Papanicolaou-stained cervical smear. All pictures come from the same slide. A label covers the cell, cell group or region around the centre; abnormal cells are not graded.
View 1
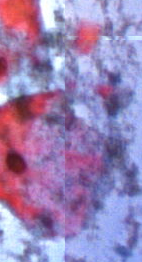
Screening result: not interpretable
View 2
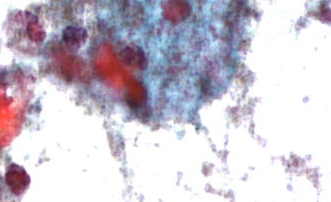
Screening result: not interpretable
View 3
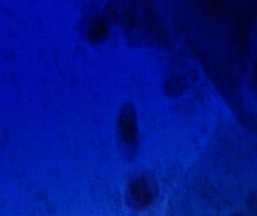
Screening result: not interpretable
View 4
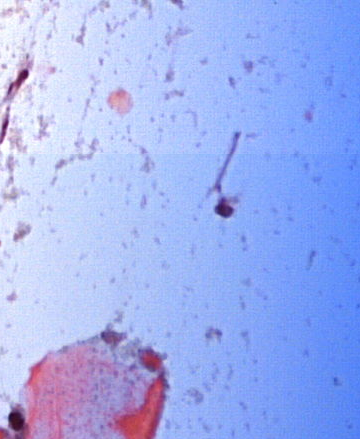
Screening result: not interpretable
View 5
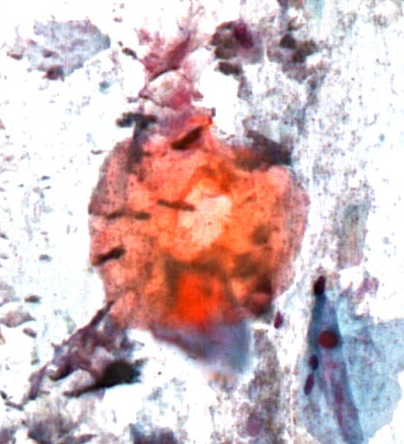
Screening result: not interpretable
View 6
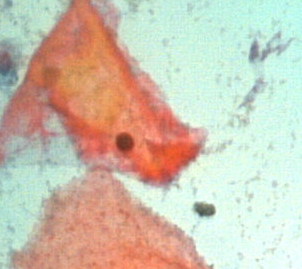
Screening result: normal, NILM
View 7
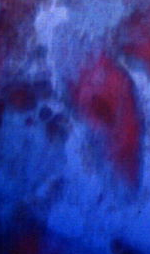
Screening result: not interpretable
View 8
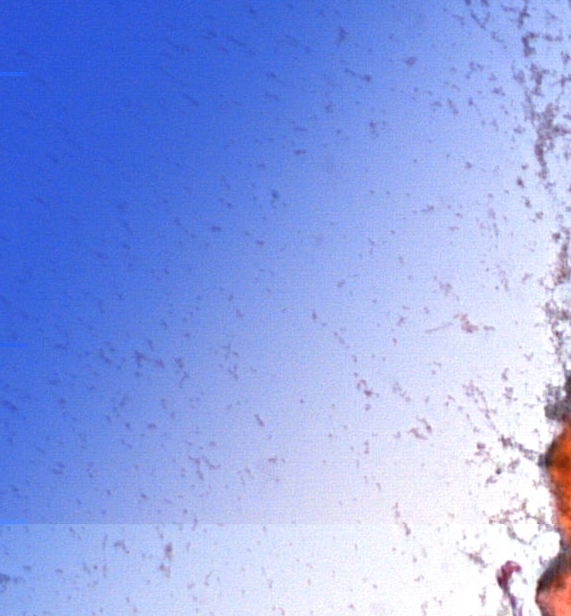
Screening result: not interpretable